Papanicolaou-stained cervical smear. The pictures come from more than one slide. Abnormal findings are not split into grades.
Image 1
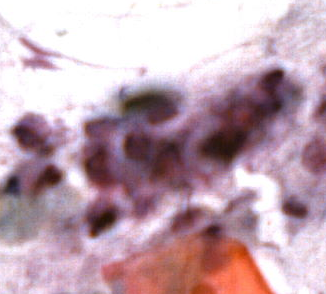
Screening result: not suitable for evaluation
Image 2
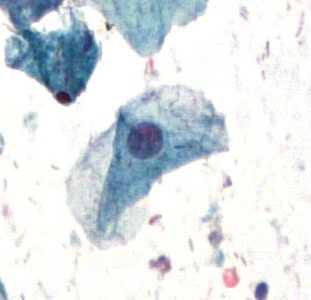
Screening result: negative for intraepithelial lesion or malignancy (NILM)
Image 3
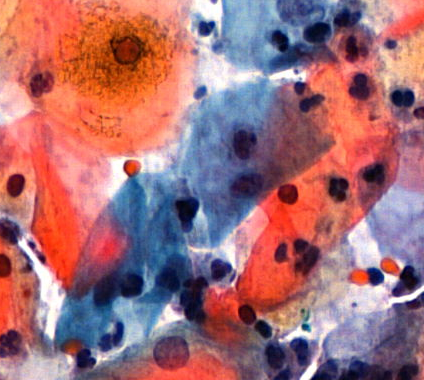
Screening result: negative for intraepithelial lesion or malignancy (NILM)
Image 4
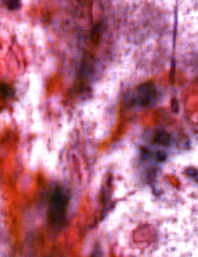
Screening result: not suitable for evaluation
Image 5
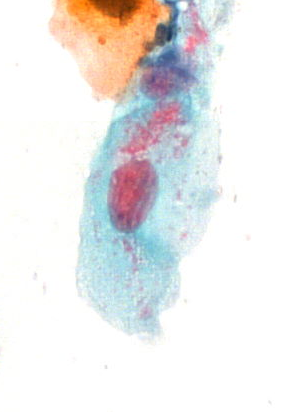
Screening result: abnormal epithelial cells
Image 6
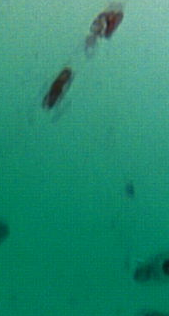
Screening result: not suitable for evaluation
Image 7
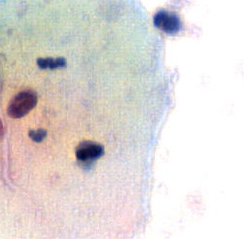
Screening result: not suitable for evaluation
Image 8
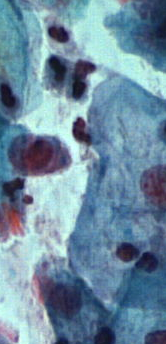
Screening result: negative for intraepithelial lesion or malignancy (NILM)